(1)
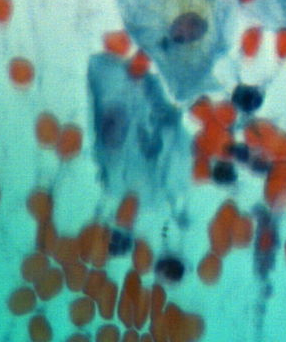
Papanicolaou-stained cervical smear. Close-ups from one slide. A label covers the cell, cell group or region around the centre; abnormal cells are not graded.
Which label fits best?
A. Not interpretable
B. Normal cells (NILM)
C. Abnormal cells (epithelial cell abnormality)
B. Normal cells (NILM)
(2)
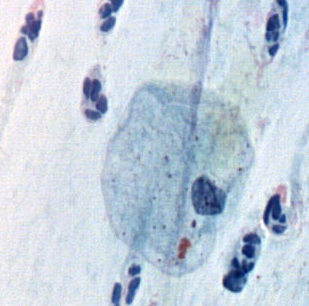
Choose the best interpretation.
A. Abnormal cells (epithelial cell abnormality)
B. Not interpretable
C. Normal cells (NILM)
C. Normal cells (NILM)